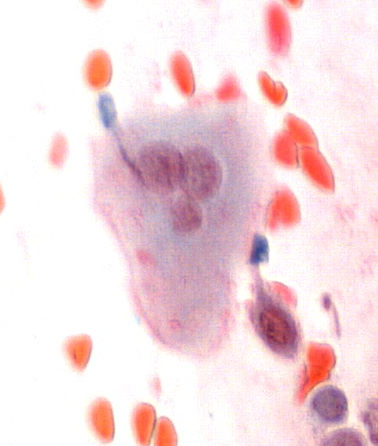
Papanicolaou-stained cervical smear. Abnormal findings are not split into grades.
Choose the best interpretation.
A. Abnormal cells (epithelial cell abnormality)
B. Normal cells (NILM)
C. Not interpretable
A. Abnormal cells (epithelial cell abnormality)